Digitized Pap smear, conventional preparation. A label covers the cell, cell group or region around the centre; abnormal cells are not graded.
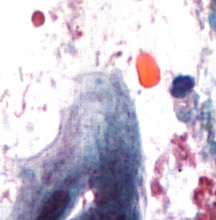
Unsuitable for assessment.